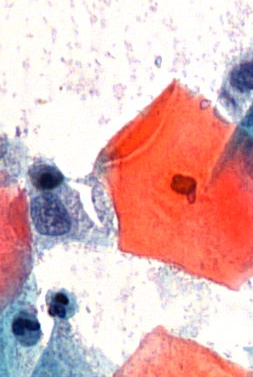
Digitized Pap smear, conventional preparation.
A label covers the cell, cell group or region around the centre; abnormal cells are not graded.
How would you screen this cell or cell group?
Seen here: normal, NILM.